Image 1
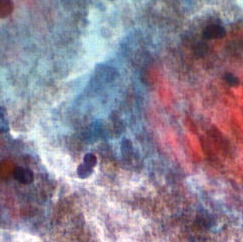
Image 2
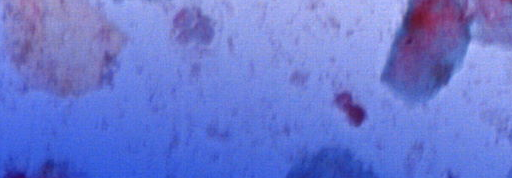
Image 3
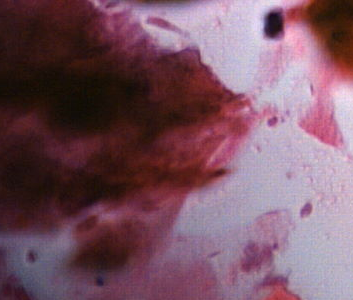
Papanicolaou-stained cervical smear.
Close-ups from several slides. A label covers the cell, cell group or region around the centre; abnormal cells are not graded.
Image 1: unsuitable for assessment
Image 2: unsuitable for assessment
Image 3: unsuitable for assessment